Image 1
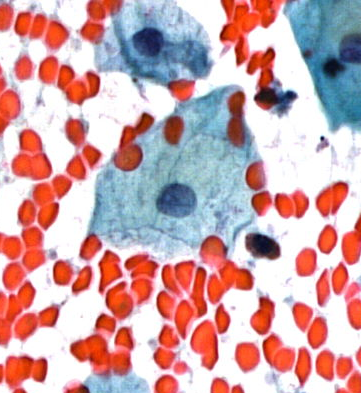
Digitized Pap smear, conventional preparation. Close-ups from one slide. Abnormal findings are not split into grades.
Seen here: normal, NILM.
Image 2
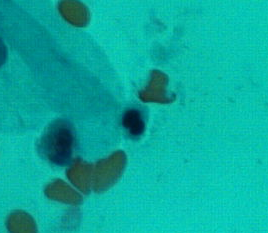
Seen here: not interpretable.